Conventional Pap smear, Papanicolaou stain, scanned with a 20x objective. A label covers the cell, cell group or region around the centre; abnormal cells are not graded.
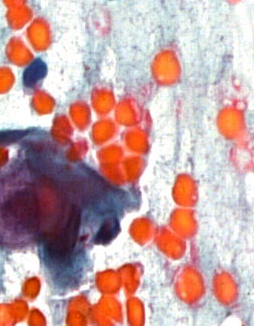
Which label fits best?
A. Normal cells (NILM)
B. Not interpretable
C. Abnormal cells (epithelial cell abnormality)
C. Abnormal cells (epithelial cell abnormality)